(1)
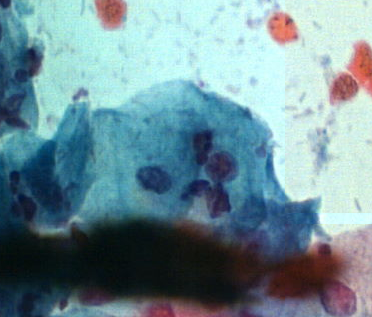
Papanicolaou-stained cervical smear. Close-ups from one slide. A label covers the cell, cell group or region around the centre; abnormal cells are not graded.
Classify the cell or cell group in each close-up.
Seen here: normal cells (NILM).
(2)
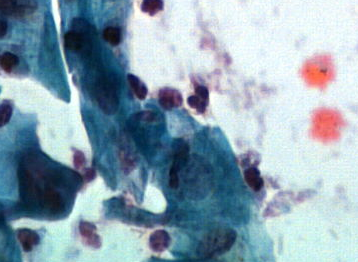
Read as epithelial cell abnormality.